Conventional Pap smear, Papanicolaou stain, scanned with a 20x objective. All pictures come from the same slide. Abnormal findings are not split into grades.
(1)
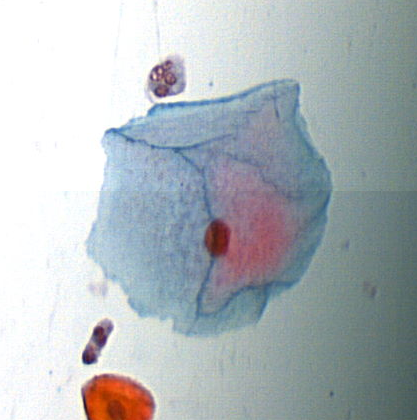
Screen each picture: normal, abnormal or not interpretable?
Read as no epithelial abnormality (NILM).
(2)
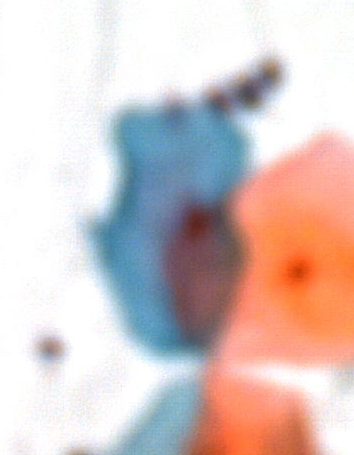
Seen here: not interpretable.
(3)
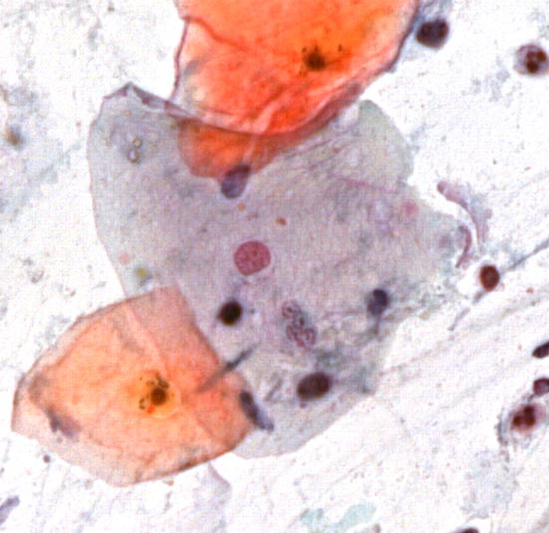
Read as no epithelial abnormality (NILM).
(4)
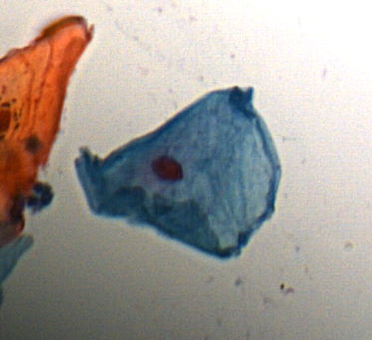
Interpretation: no epithelial abnormality (NILM).
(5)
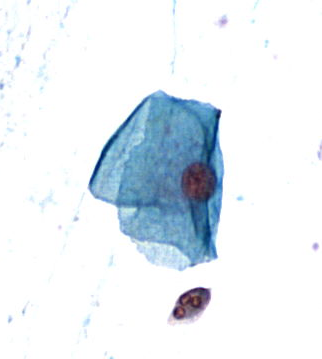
Seen here: no epithelial abnormality (NILM).